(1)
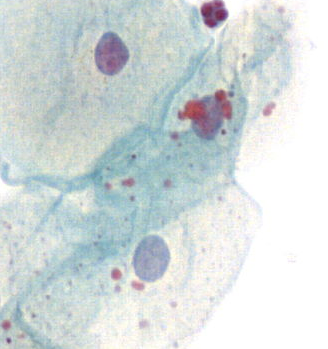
Cervical cytology (conventional smear), Papanicolaou stain.
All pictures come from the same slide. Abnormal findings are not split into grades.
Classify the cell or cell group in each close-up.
Interpretation: no epithelial abnormality (NILM).
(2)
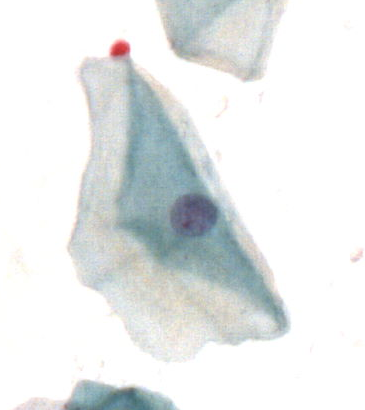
Classified as no epithelial abnormality (NILM).